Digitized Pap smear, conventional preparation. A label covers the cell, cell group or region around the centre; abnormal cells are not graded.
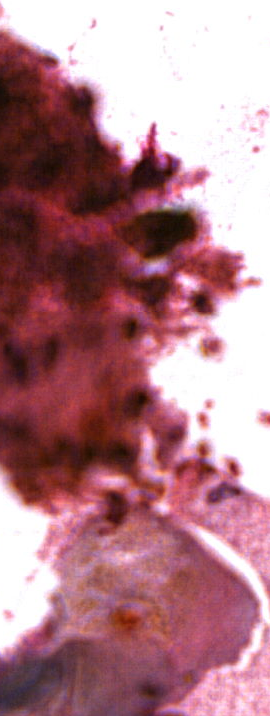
Classified as unsuitable for assessment.